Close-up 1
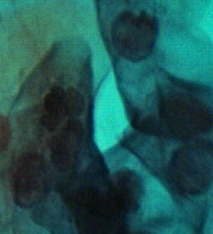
Papanicolaou-stained cervical smear.
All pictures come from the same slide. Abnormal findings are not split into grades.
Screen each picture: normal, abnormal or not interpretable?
Classified as abnormal cells (epithelial cell abnormality).
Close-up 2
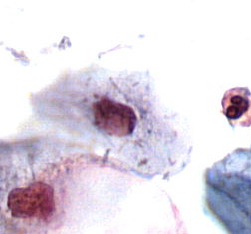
Seen here: abnormal cells (epithelial cell abnormality).
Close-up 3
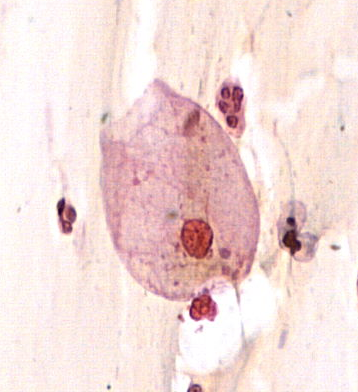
No epithelial abnormality (NILM).
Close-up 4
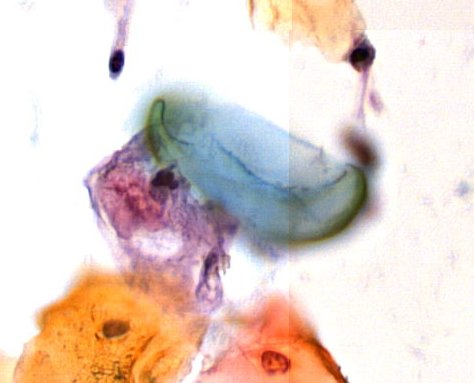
No epithelial abnormality (NILM).
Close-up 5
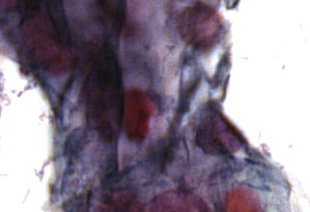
Interpretation: abnormal cells (epithelial cell abnormality).